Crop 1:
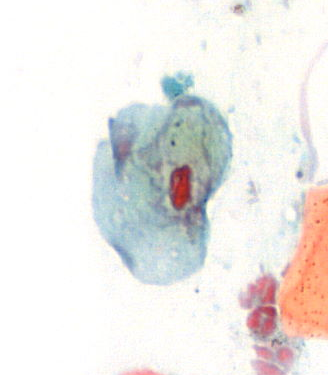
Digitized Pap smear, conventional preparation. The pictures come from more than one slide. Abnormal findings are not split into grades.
{"screening_result": "normal cells (NILM)"}
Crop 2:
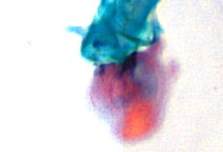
{"screening_result": "not interpretable"}
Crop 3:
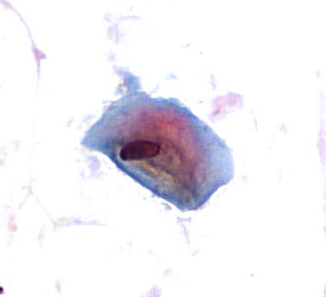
{"screening_result": "normal cells (NILM)"}